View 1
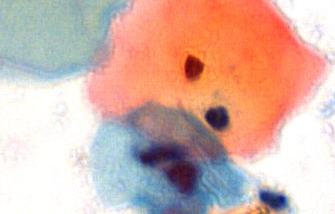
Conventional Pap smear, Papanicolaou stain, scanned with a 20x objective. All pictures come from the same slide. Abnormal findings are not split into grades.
Not suitable for evaluation.
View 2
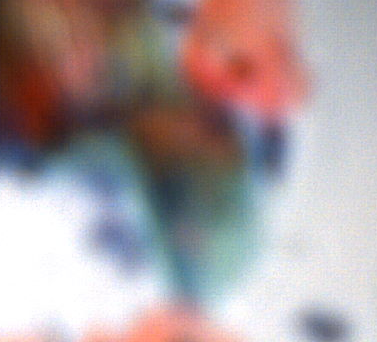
Read as not suitable for evaluation.